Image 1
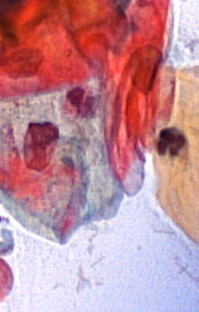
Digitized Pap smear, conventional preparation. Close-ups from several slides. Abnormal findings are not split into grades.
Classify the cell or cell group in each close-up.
Classified as normal, NILM.
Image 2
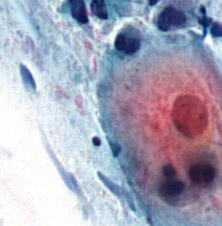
Classified as normal, NILM.
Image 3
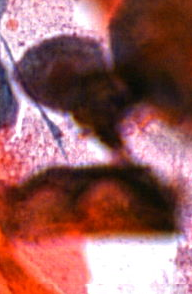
Read as unsuitable for assessment.
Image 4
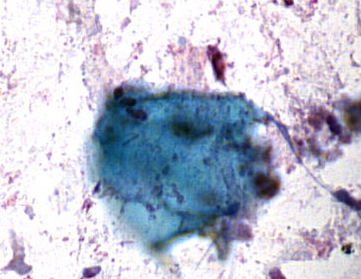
Interpretation: unsuitable for assessment.
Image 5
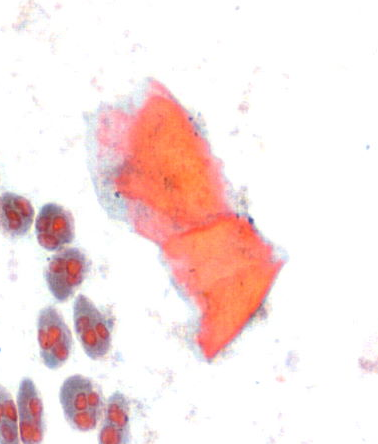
Classified as epithelial cell abnormality.